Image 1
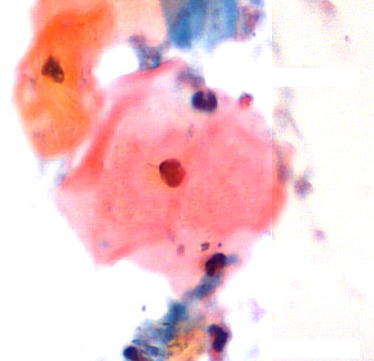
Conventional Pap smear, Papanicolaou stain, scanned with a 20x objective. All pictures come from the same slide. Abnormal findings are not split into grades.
Seen here: no epithelial abnormality (NILM).
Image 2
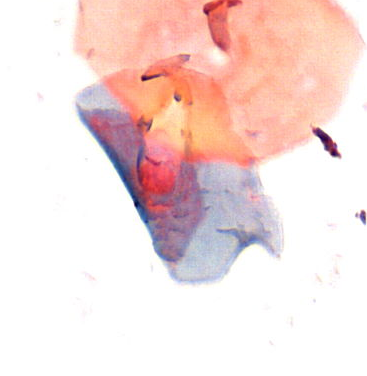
Unsuitable for assessment.
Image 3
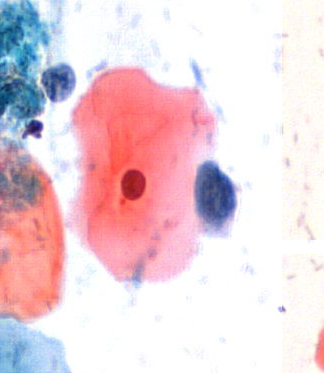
Interpretation: no epithelial abnormality (NILM).
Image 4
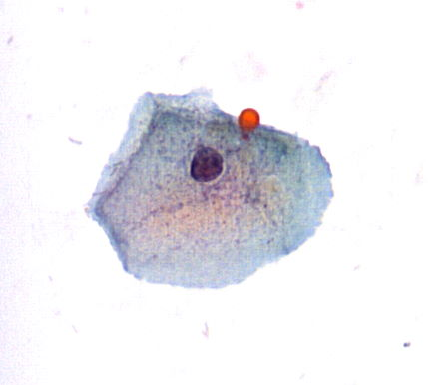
Classified as no epithelial abnormality (NILM).
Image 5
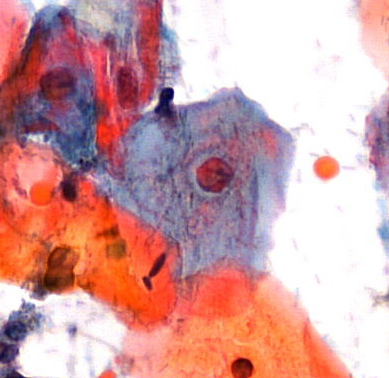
Classified as no epithelial abnormality (NILM).
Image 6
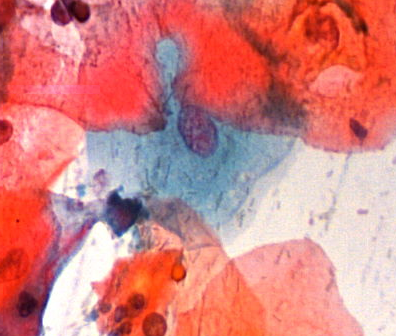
Classified as no epithelial abnormality (NILM).
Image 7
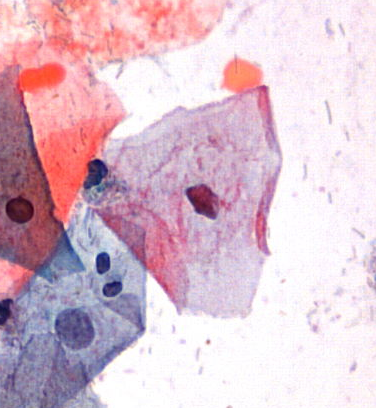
Seen here: no epithelial abnormality (NILM).
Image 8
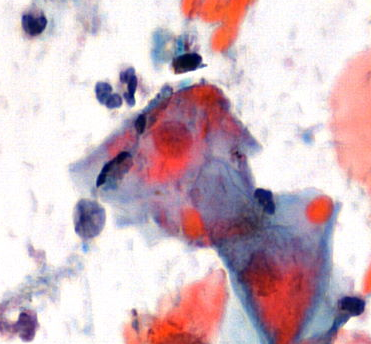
No epithelial abnormality (NILM).